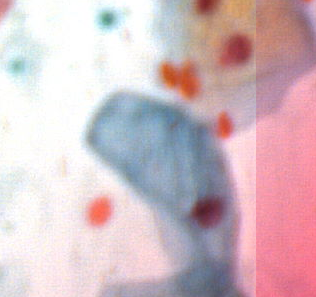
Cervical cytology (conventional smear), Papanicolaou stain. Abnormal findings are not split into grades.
Classified as not suitable for evaluation.